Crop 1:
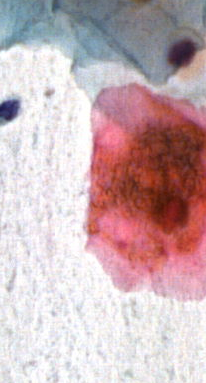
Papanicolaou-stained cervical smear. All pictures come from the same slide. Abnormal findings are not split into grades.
Seen here: not interpretable.
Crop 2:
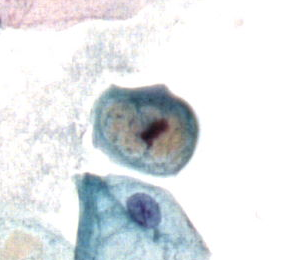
Read as negative for intraepithelial lesion or malignancy (NILM).
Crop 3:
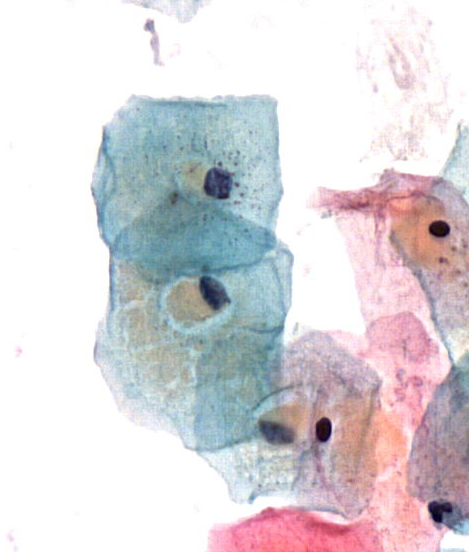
Classified as negative for intraepithelial lesion or malignancy (NILM).
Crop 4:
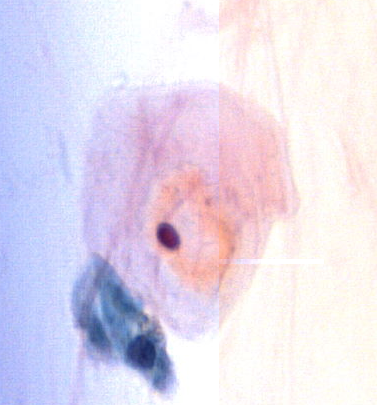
Interpretation: negative for intraepithelial lesion or malignancy (NILM).
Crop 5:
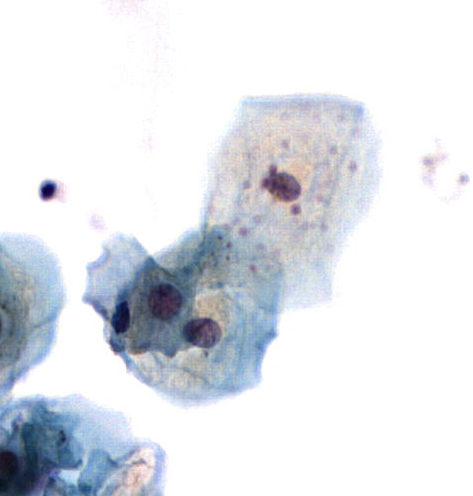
Read as negative for intraepithelial lesion or malignancy (NILM).